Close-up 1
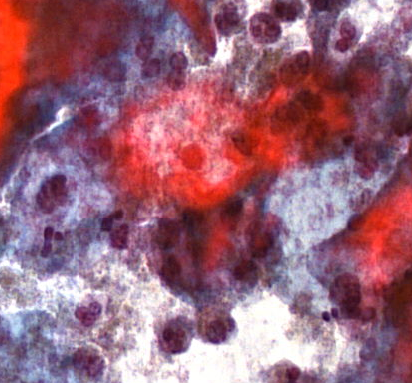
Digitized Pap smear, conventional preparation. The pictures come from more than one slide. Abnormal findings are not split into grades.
Seen here: unsuitable for assessment.
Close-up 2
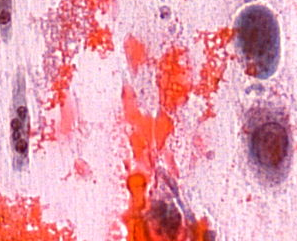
Normal cells (NILM).
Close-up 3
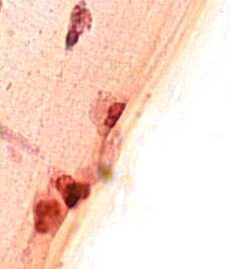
Interpretation: abnormal epithelial cells.
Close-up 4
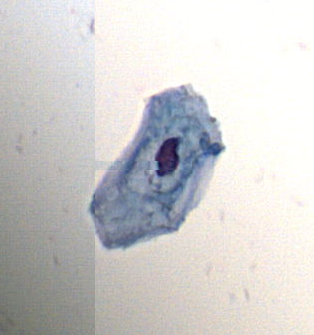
Classified as unsuitable for assessment.
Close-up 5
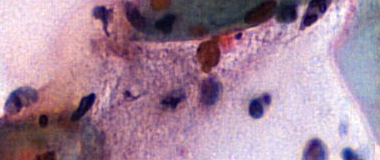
Read as unsuitable for assessment.